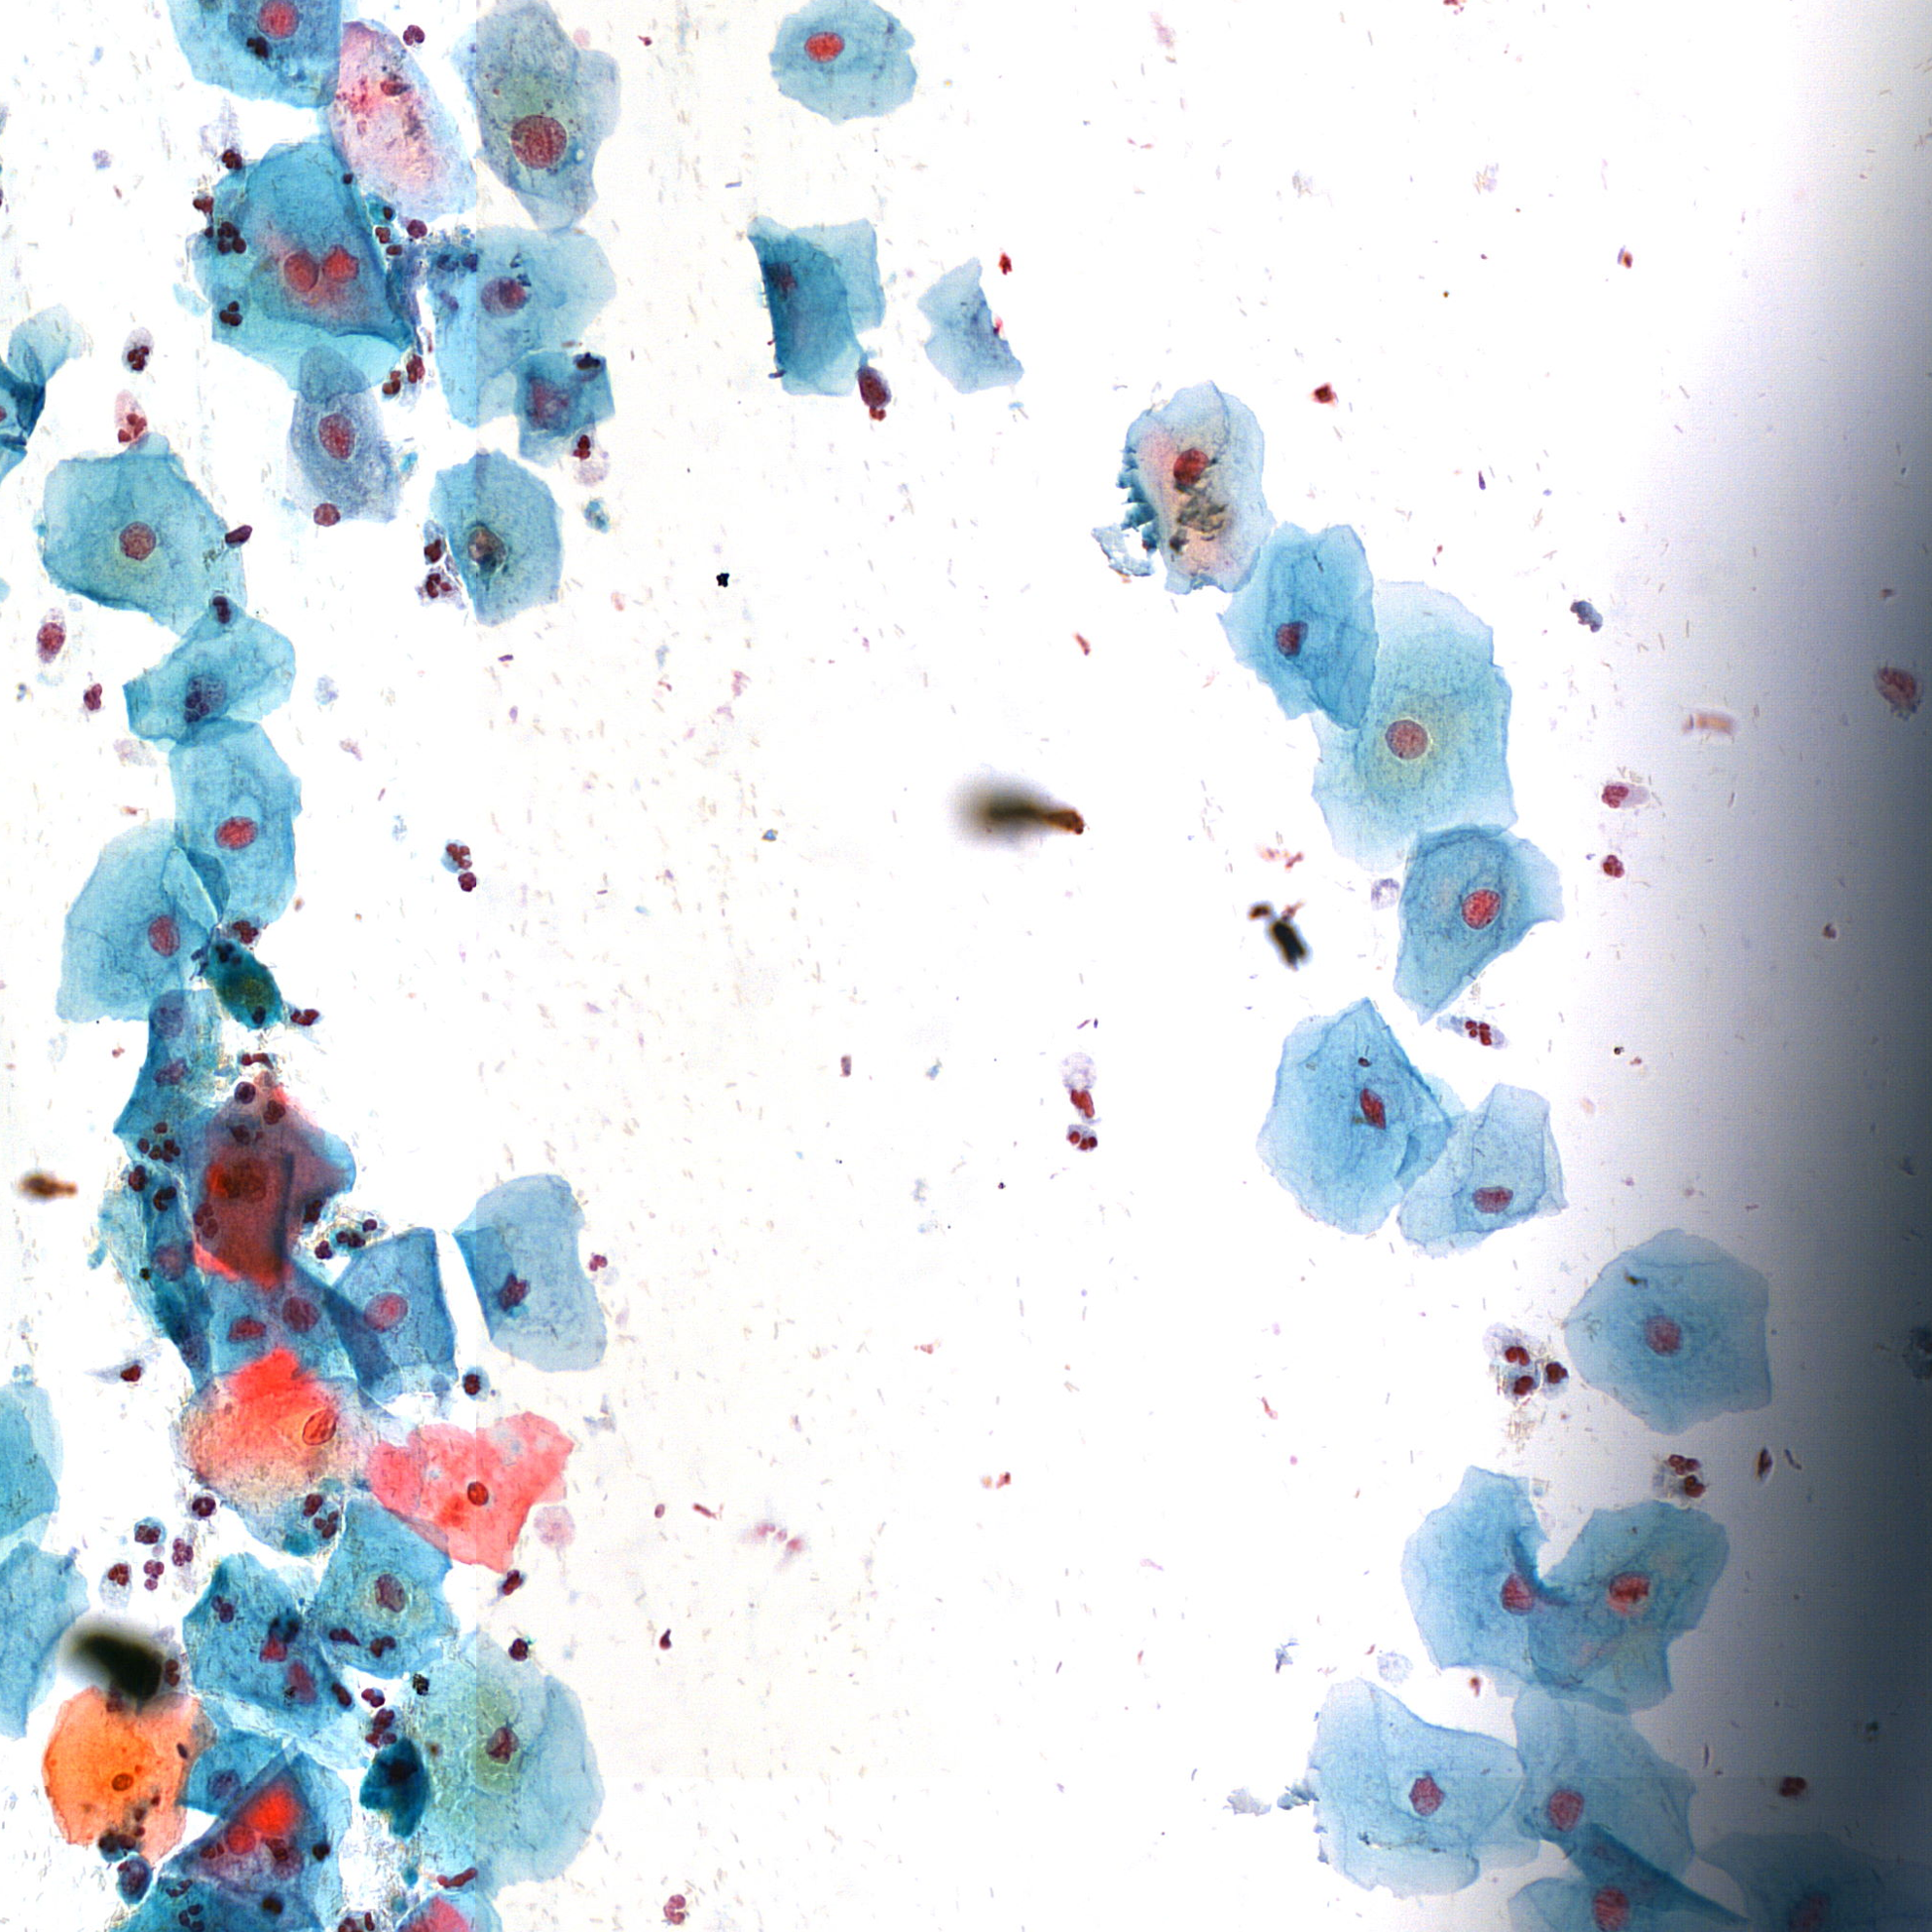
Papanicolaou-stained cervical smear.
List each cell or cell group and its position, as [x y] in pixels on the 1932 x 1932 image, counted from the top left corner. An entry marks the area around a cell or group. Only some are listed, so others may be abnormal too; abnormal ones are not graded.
Normal, NILM at [839 57]
Epithelial cell abnormality at [536 135]
Normal, NILM at [815 306]
Normal, NILM at [495 541]
Normal, NILM at [1413 1130]
Normal, NILM at [1666 1332]
Normal, NILM at [128 1744]
Normal, NILM at [294 1818]
Normal, NILM at [210 1909]